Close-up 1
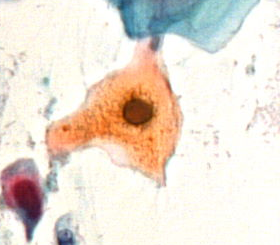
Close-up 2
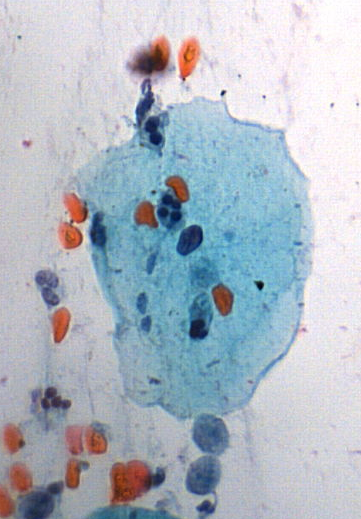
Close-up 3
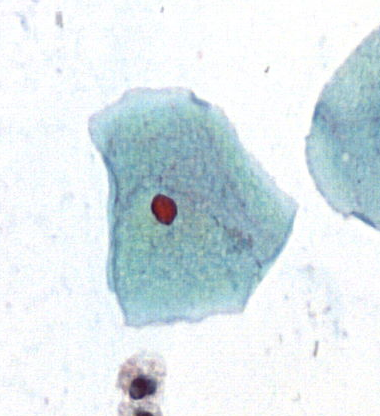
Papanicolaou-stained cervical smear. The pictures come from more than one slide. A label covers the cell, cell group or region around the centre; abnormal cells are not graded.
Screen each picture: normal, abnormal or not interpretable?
Close-up 1: normal, NILM
Close-up 2: normal, NILM
Close-up 3: normal, NILM